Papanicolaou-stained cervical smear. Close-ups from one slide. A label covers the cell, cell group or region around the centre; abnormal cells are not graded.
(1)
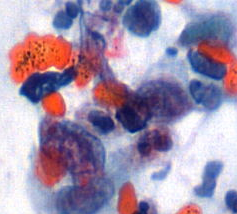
Screening result: epithelial cell abnormality
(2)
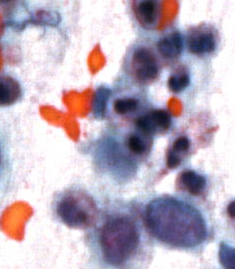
Screening result: epithelial cell abnormality
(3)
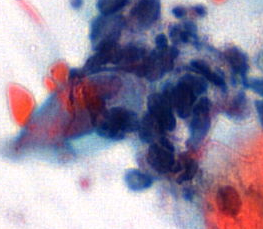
Screening result: epithelial cell abnormality
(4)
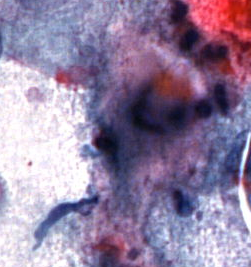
Screening result: unsuitable for assessment
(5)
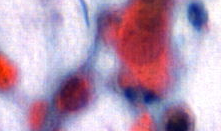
Screening result: epithelial cell abnormality
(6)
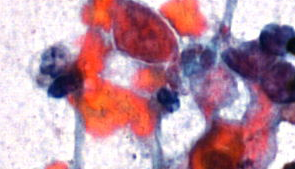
Screening result: epithelial cell abnormality